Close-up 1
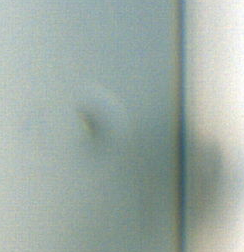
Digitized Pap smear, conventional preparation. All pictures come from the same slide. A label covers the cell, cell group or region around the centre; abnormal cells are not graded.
Screening result: unsuitable for assessment
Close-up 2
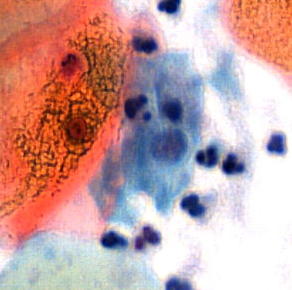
Screening result: unsuitable for assessment
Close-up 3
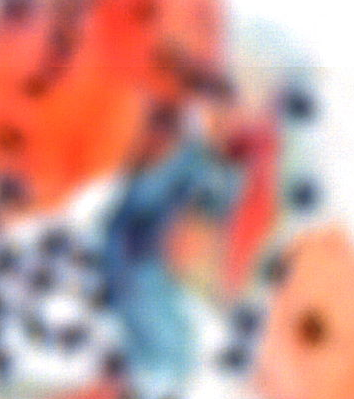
Screening result: unsuitable for assessment